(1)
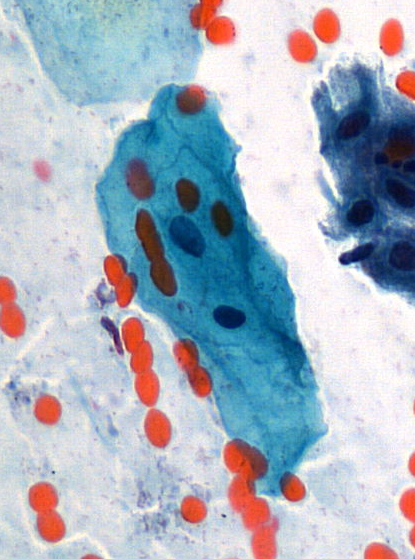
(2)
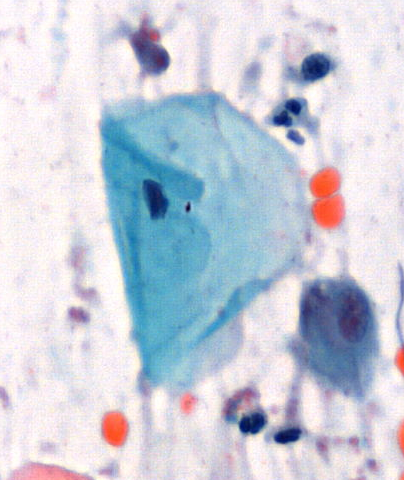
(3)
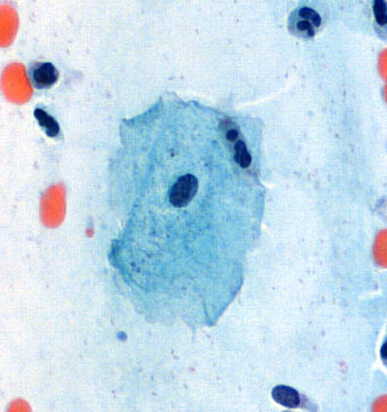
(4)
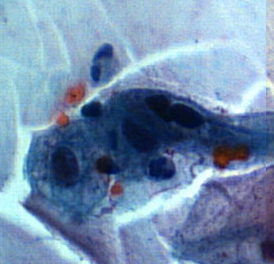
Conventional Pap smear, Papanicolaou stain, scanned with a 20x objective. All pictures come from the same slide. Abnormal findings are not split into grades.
Image 1: normal, NILM
Image 2: normal, NILM
Image 3: normal, NILM
Image 4: abnormal epithelial cells